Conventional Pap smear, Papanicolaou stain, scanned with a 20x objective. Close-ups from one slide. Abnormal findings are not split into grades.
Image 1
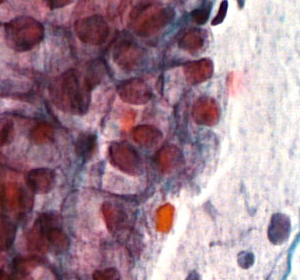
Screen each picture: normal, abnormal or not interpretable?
Read as normal cells (NILM).
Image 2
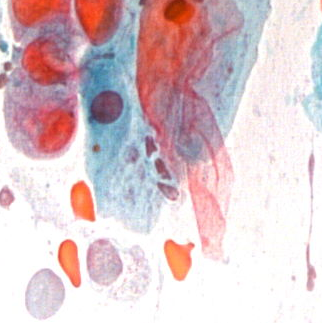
Abnormal cells (epithelial cell abnormality).
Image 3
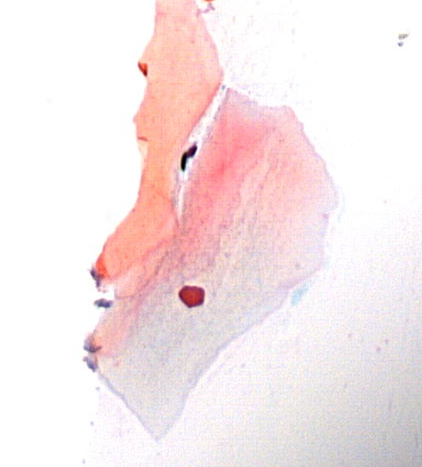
Seen here: normal cells (NILM).
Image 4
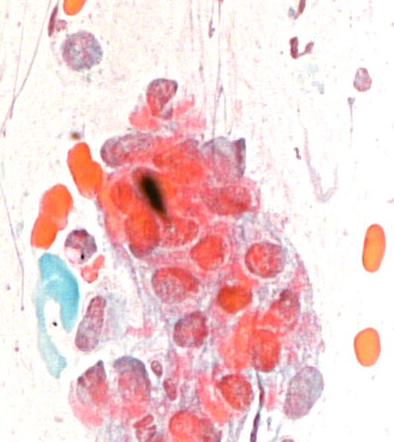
Read as abnormal cells (epithelial cell abnormality).